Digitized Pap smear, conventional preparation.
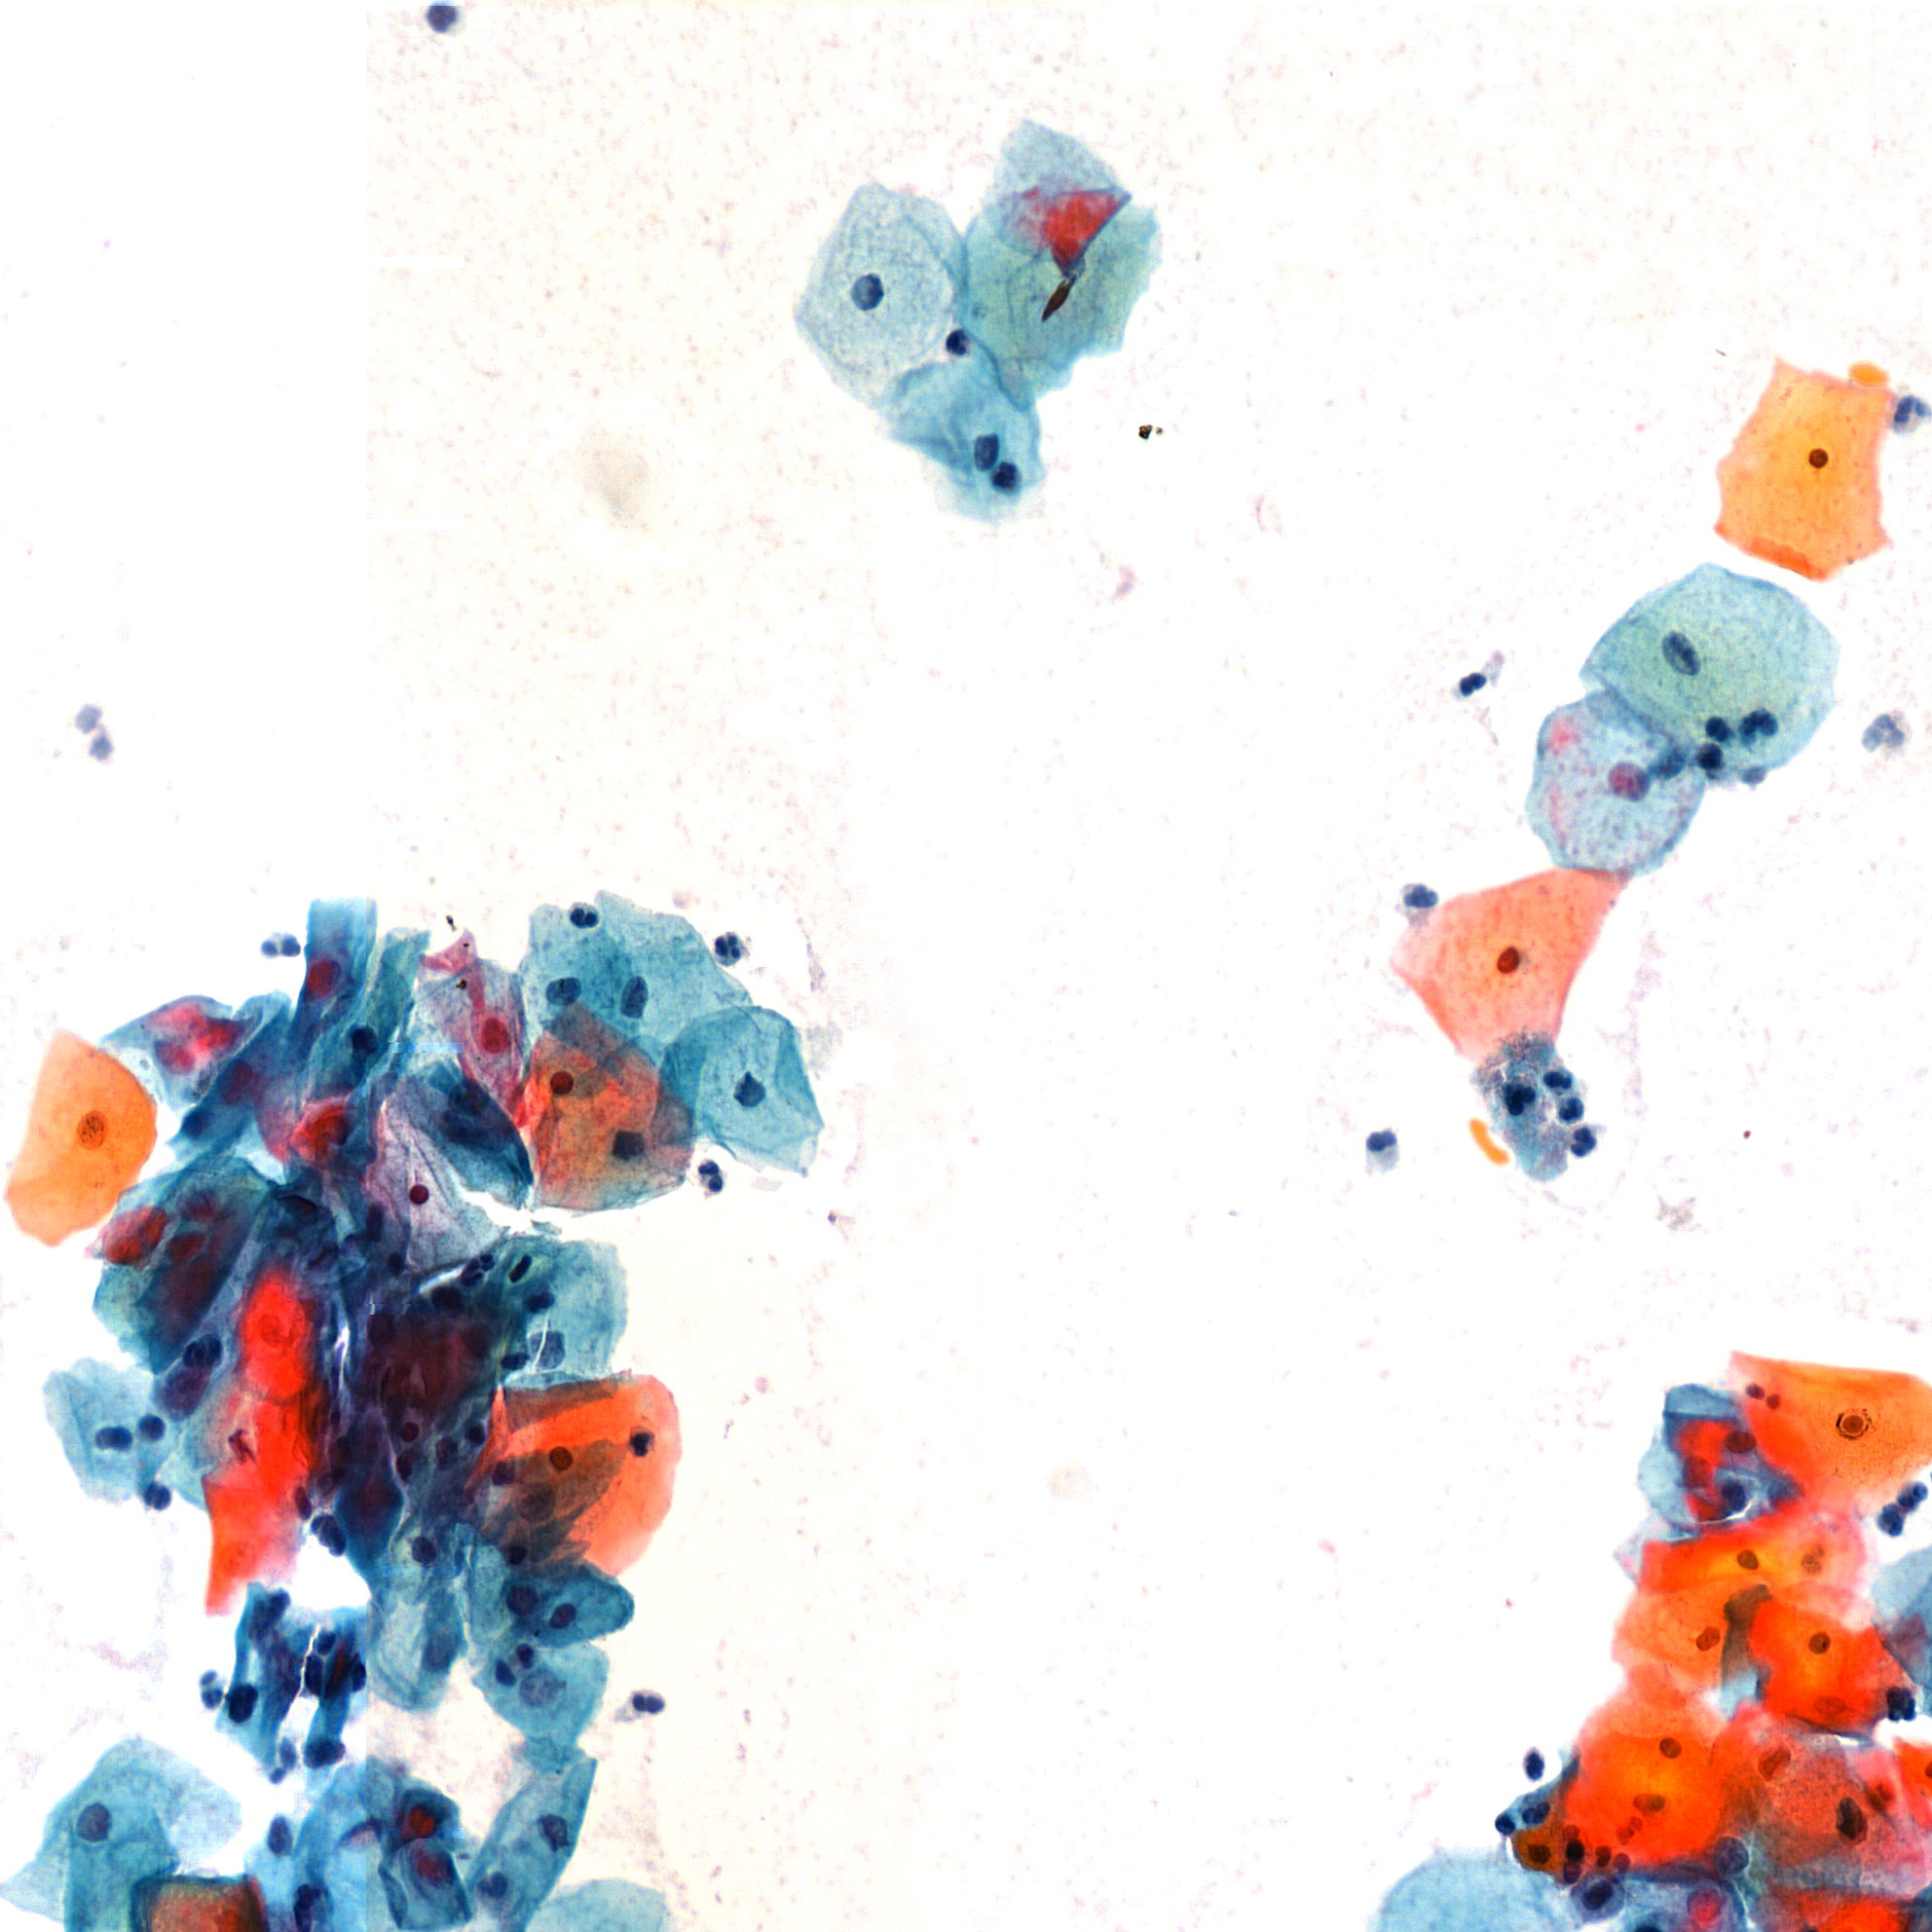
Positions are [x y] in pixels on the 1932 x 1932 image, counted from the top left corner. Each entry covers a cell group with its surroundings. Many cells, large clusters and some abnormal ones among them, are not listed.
- [1789 477]: normal cells (NILM)
- [1507 1003]: normal cells (NILM)
- [509 1285]: normal cells (NILM)
- [570 1454]: normal cells (NILM)
- [155 1814]: normal cells (NILM)